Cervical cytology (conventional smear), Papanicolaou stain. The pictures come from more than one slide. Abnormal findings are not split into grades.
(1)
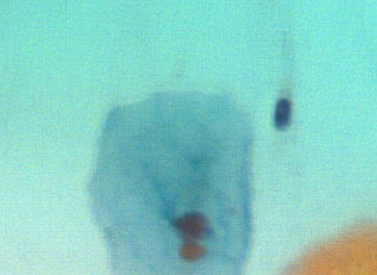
Classified as normal, NILM.
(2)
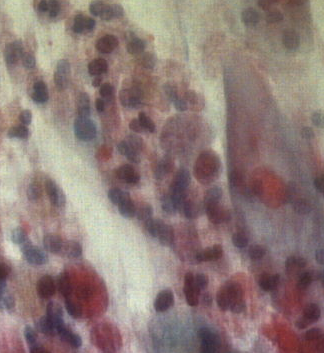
Unsuitable for assessment.
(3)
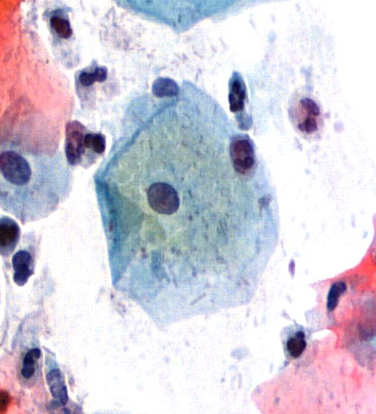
Classified as normal, NILM.
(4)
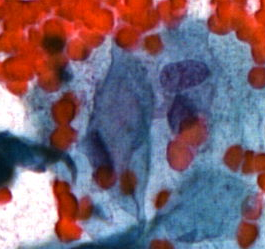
Classified as normal, NILM.